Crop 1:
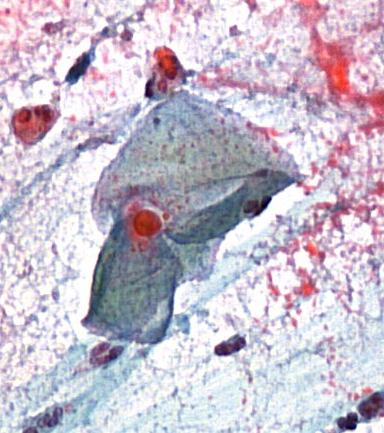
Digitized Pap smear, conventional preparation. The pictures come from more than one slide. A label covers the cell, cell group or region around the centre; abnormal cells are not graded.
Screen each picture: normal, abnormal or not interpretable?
Normal, NILM.
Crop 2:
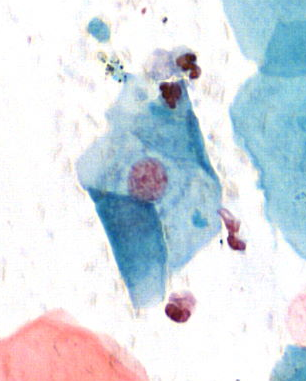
Normal, NILM.
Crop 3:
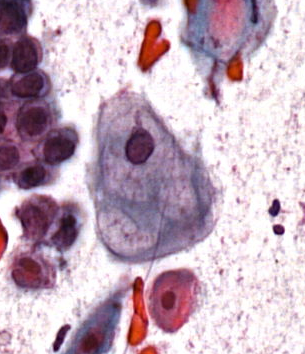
Normal, NILM.
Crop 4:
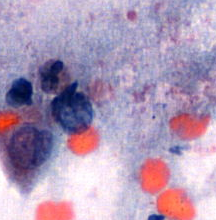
Read as epithelial cell abnormality.
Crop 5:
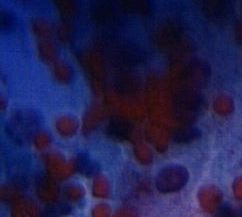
Classified as not suitable for evaluation.